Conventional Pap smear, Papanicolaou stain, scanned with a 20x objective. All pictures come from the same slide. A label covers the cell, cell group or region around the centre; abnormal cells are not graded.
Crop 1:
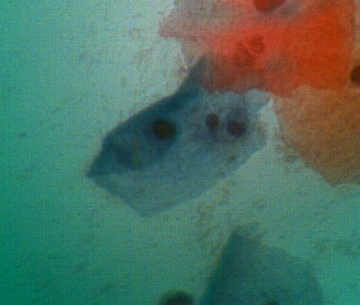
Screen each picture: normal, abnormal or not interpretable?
Interpretation: negative for intraepithelial lesion or malignancy (NILM).
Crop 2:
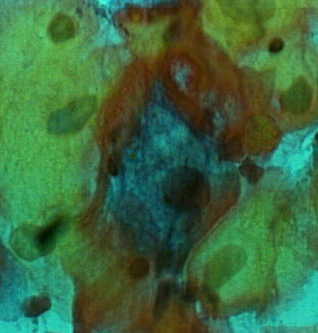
Seen here: abnormal epithelial cells.
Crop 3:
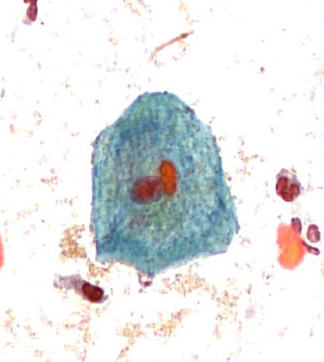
Classified as negative for intraepithelial lesion or malignancy (NILM).
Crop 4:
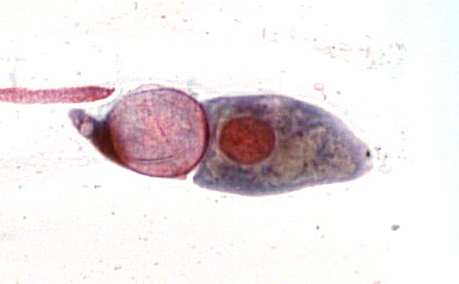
Abnormal epithelial cells.